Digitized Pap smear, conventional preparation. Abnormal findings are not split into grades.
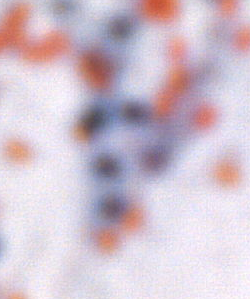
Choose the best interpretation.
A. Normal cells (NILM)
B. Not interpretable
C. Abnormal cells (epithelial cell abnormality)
B. Not interpretable